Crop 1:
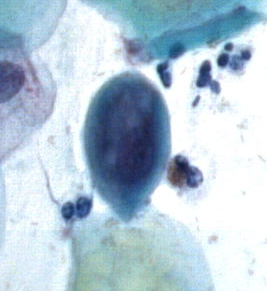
Papanicolaou-stained cervical smear.
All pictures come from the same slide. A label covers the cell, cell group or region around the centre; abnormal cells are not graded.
Read as abnormal epithelial cells.
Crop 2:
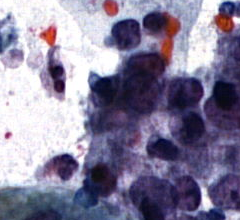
Seen here: abnormal epithelial cells.
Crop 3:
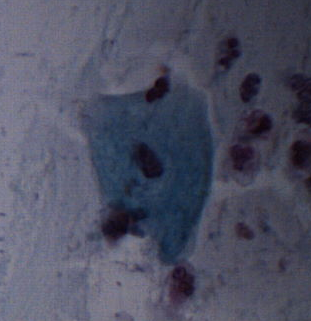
Read as normal, NILM.
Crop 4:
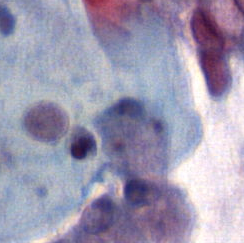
Read as normal, NILM.
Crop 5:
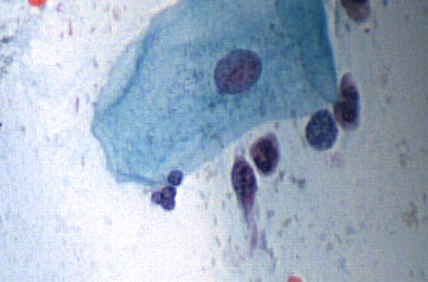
Interpretation: normal, NILM.